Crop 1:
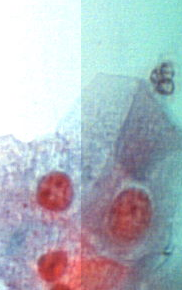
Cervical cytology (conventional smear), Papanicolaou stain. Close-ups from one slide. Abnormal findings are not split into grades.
Classified as abnormal cells (epithelial cell abnormality).
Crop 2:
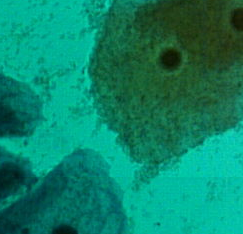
Read as no epithelial abnormality (NILM).
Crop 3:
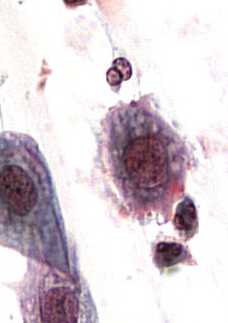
Abnormal cells (epithelial cell abnormality).
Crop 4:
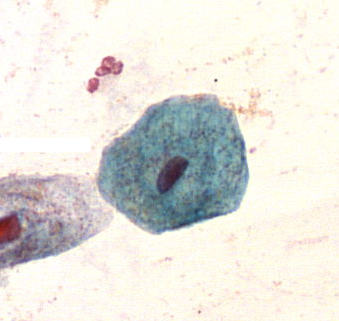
Interpretation: no epithelial abnormality (NILM).